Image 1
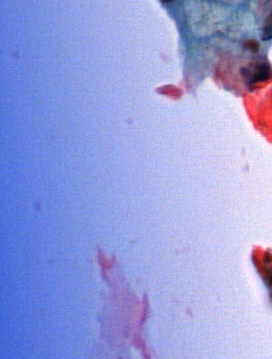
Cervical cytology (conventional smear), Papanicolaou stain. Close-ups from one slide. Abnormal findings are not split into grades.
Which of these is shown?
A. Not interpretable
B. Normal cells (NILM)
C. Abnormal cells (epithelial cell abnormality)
A. Not interpretable
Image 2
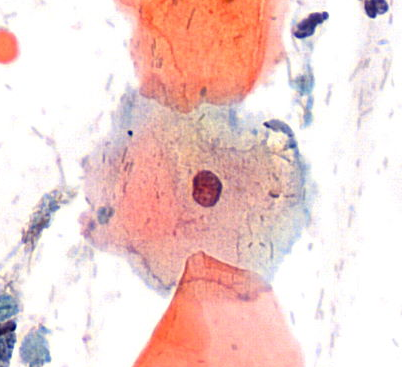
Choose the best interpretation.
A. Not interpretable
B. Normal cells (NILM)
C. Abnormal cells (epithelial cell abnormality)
B. Normal cells (NILM)
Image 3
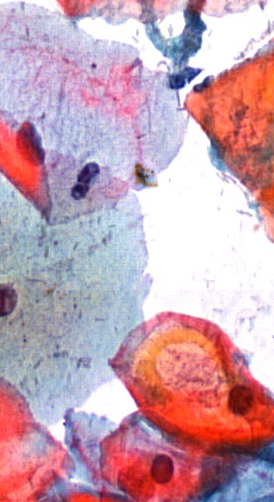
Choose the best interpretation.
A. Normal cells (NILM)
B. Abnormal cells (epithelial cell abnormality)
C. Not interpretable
A. Normal cells (NILM)